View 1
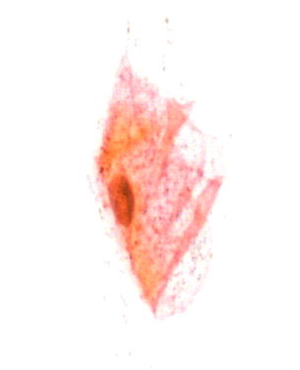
Digitized Pap smear, conventional preparation.
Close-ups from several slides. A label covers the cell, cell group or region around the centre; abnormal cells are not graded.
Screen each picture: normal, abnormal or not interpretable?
Seen here: normal, NILM.
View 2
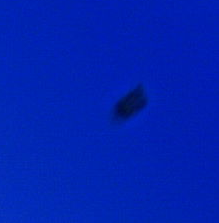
Not suitable for evaluation.
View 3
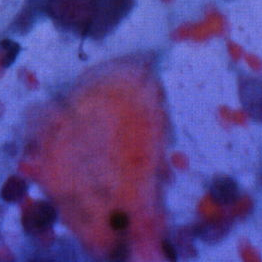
Not suitable for evaluation.
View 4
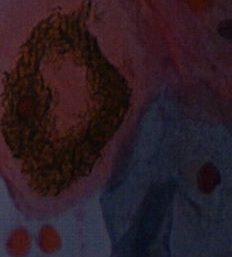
Read as normal, NILM.